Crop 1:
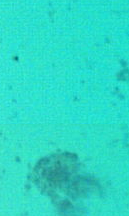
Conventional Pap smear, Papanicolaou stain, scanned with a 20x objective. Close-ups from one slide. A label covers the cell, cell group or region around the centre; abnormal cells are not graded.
Seen here: not suitable for evaluation.
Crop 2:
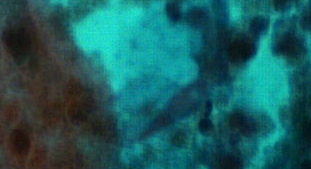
Seen here: not suitable for evaluation.
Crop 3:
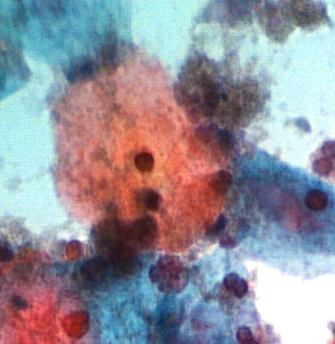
Read as negative for intraepithelial lesion or malignancy (NILM).
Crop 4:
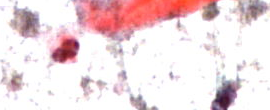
Classified as not suitable for evaluation.
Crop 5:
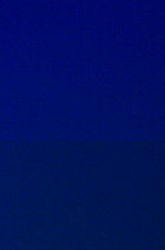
Seen here: not suitable for evaluation.
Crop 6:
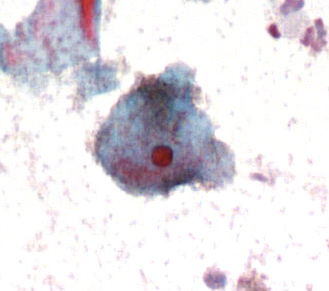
Interpretation: negative for intraepithelial lesion or malignancy (NILM).
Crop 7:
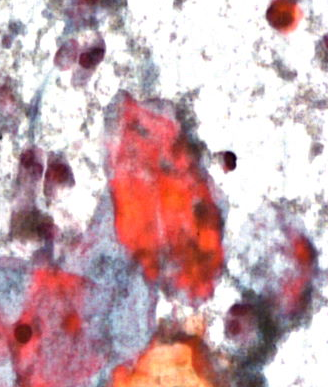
Classified as not suitable for evaluation.
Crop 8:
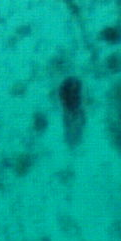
Seen here: not suitable for evaluation.